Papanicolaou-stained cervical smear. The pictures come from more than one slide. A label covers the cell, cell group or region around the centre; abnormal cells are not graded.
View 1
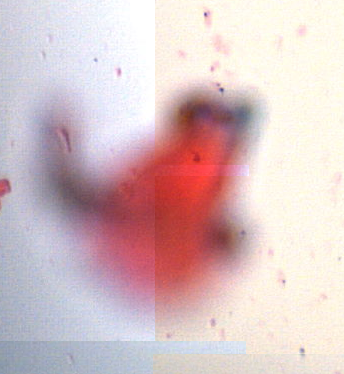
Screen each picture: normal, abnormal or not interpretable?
Not suitable for evaluation.
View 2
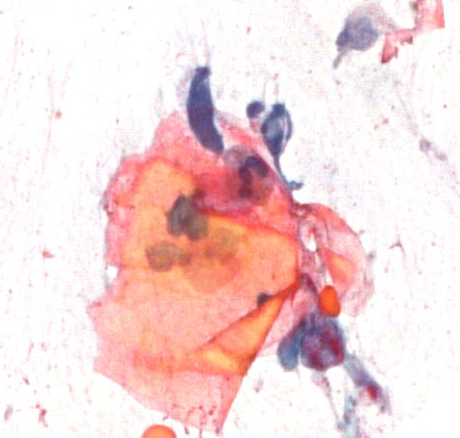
Seen here: normal, NILM.
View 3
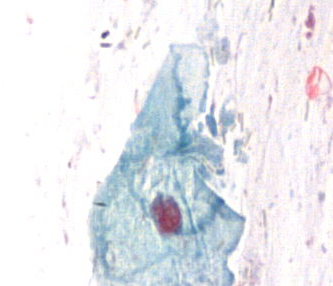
Normal, NILM.
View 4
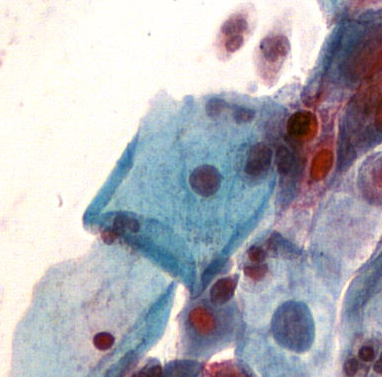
Classified as epithelial cell abnormality.